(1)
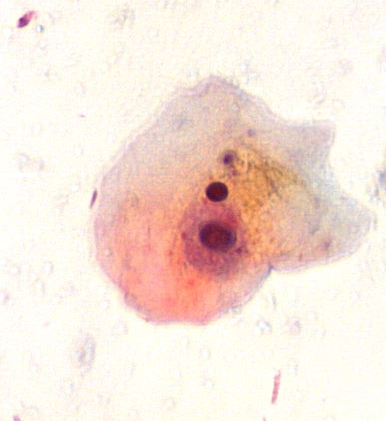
Conventional Pap smear, Papanicolaou stain, scanned with a 20x objective.
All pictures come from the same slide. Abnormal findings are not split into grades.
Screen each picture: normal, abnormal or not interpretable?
Seen here: normal, NILM.
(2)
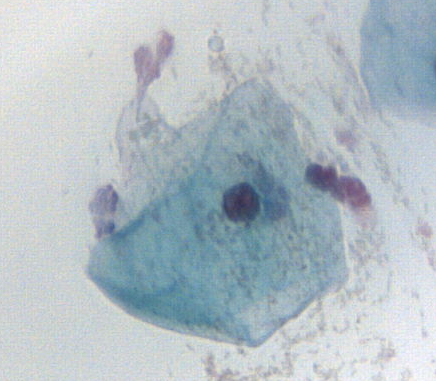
Normal, NILM.
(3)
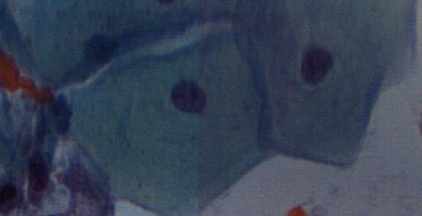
Classified as normal, NILM.
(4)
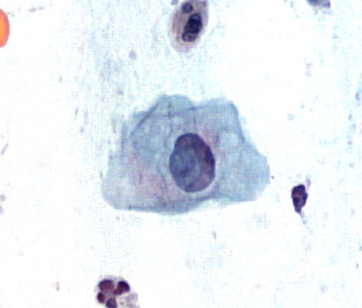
Read as epithelial cell abnormality.